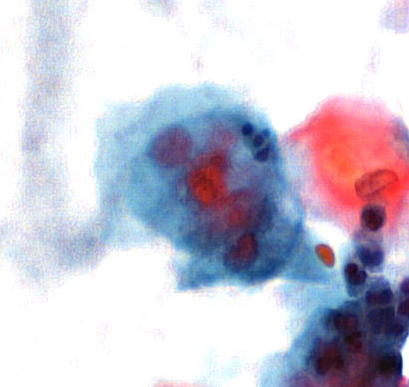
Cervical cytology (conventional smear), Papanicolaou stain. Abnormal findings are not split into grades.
Normal cells (NILM).